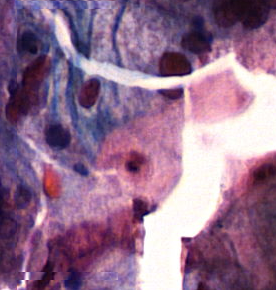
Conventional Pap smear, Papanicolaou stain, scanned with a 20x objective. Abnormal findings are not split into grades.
Screening result: normal cells (NILM)